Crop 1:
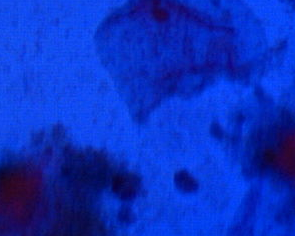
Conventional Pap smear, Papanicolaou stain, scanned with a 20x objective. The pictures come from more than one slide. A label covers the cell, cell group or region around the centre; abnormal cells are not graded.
Screening result: not suitable for evaluation
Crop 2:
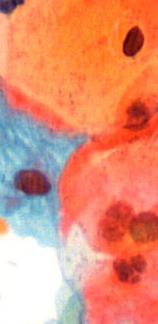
Screening result: negative for intraepithelial lesion or malignancy (NILM)
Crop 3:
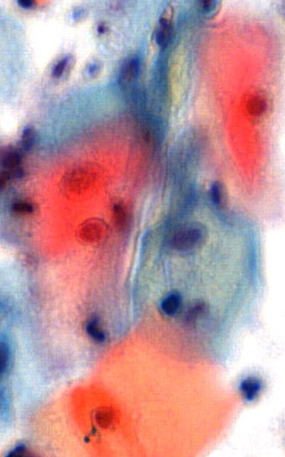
Screening result: not suitable for evaluation
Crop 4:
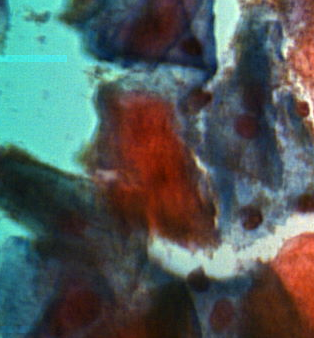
Screening result: negative for intraepithelial lesion or malignancy (NILM)